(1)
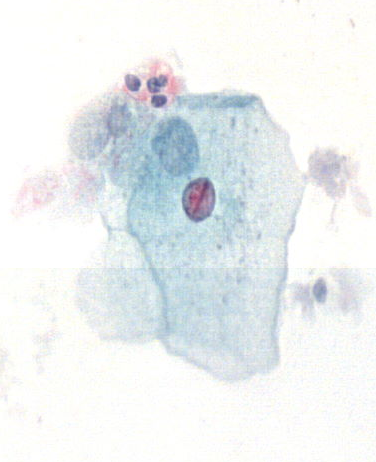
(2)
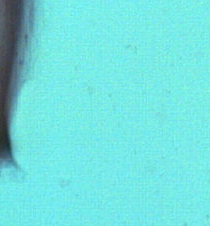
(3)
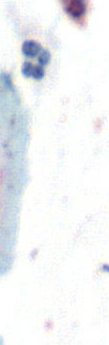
Digitized Pap smear, conventional preparation.
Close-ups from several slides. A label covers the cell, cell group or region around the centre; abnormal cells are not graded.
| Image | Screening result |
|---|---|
| 1 | negative for intraepithelial lesion or malignancy (NILM) |
| 2 | not interpretable |
| 3 | not interpretable |